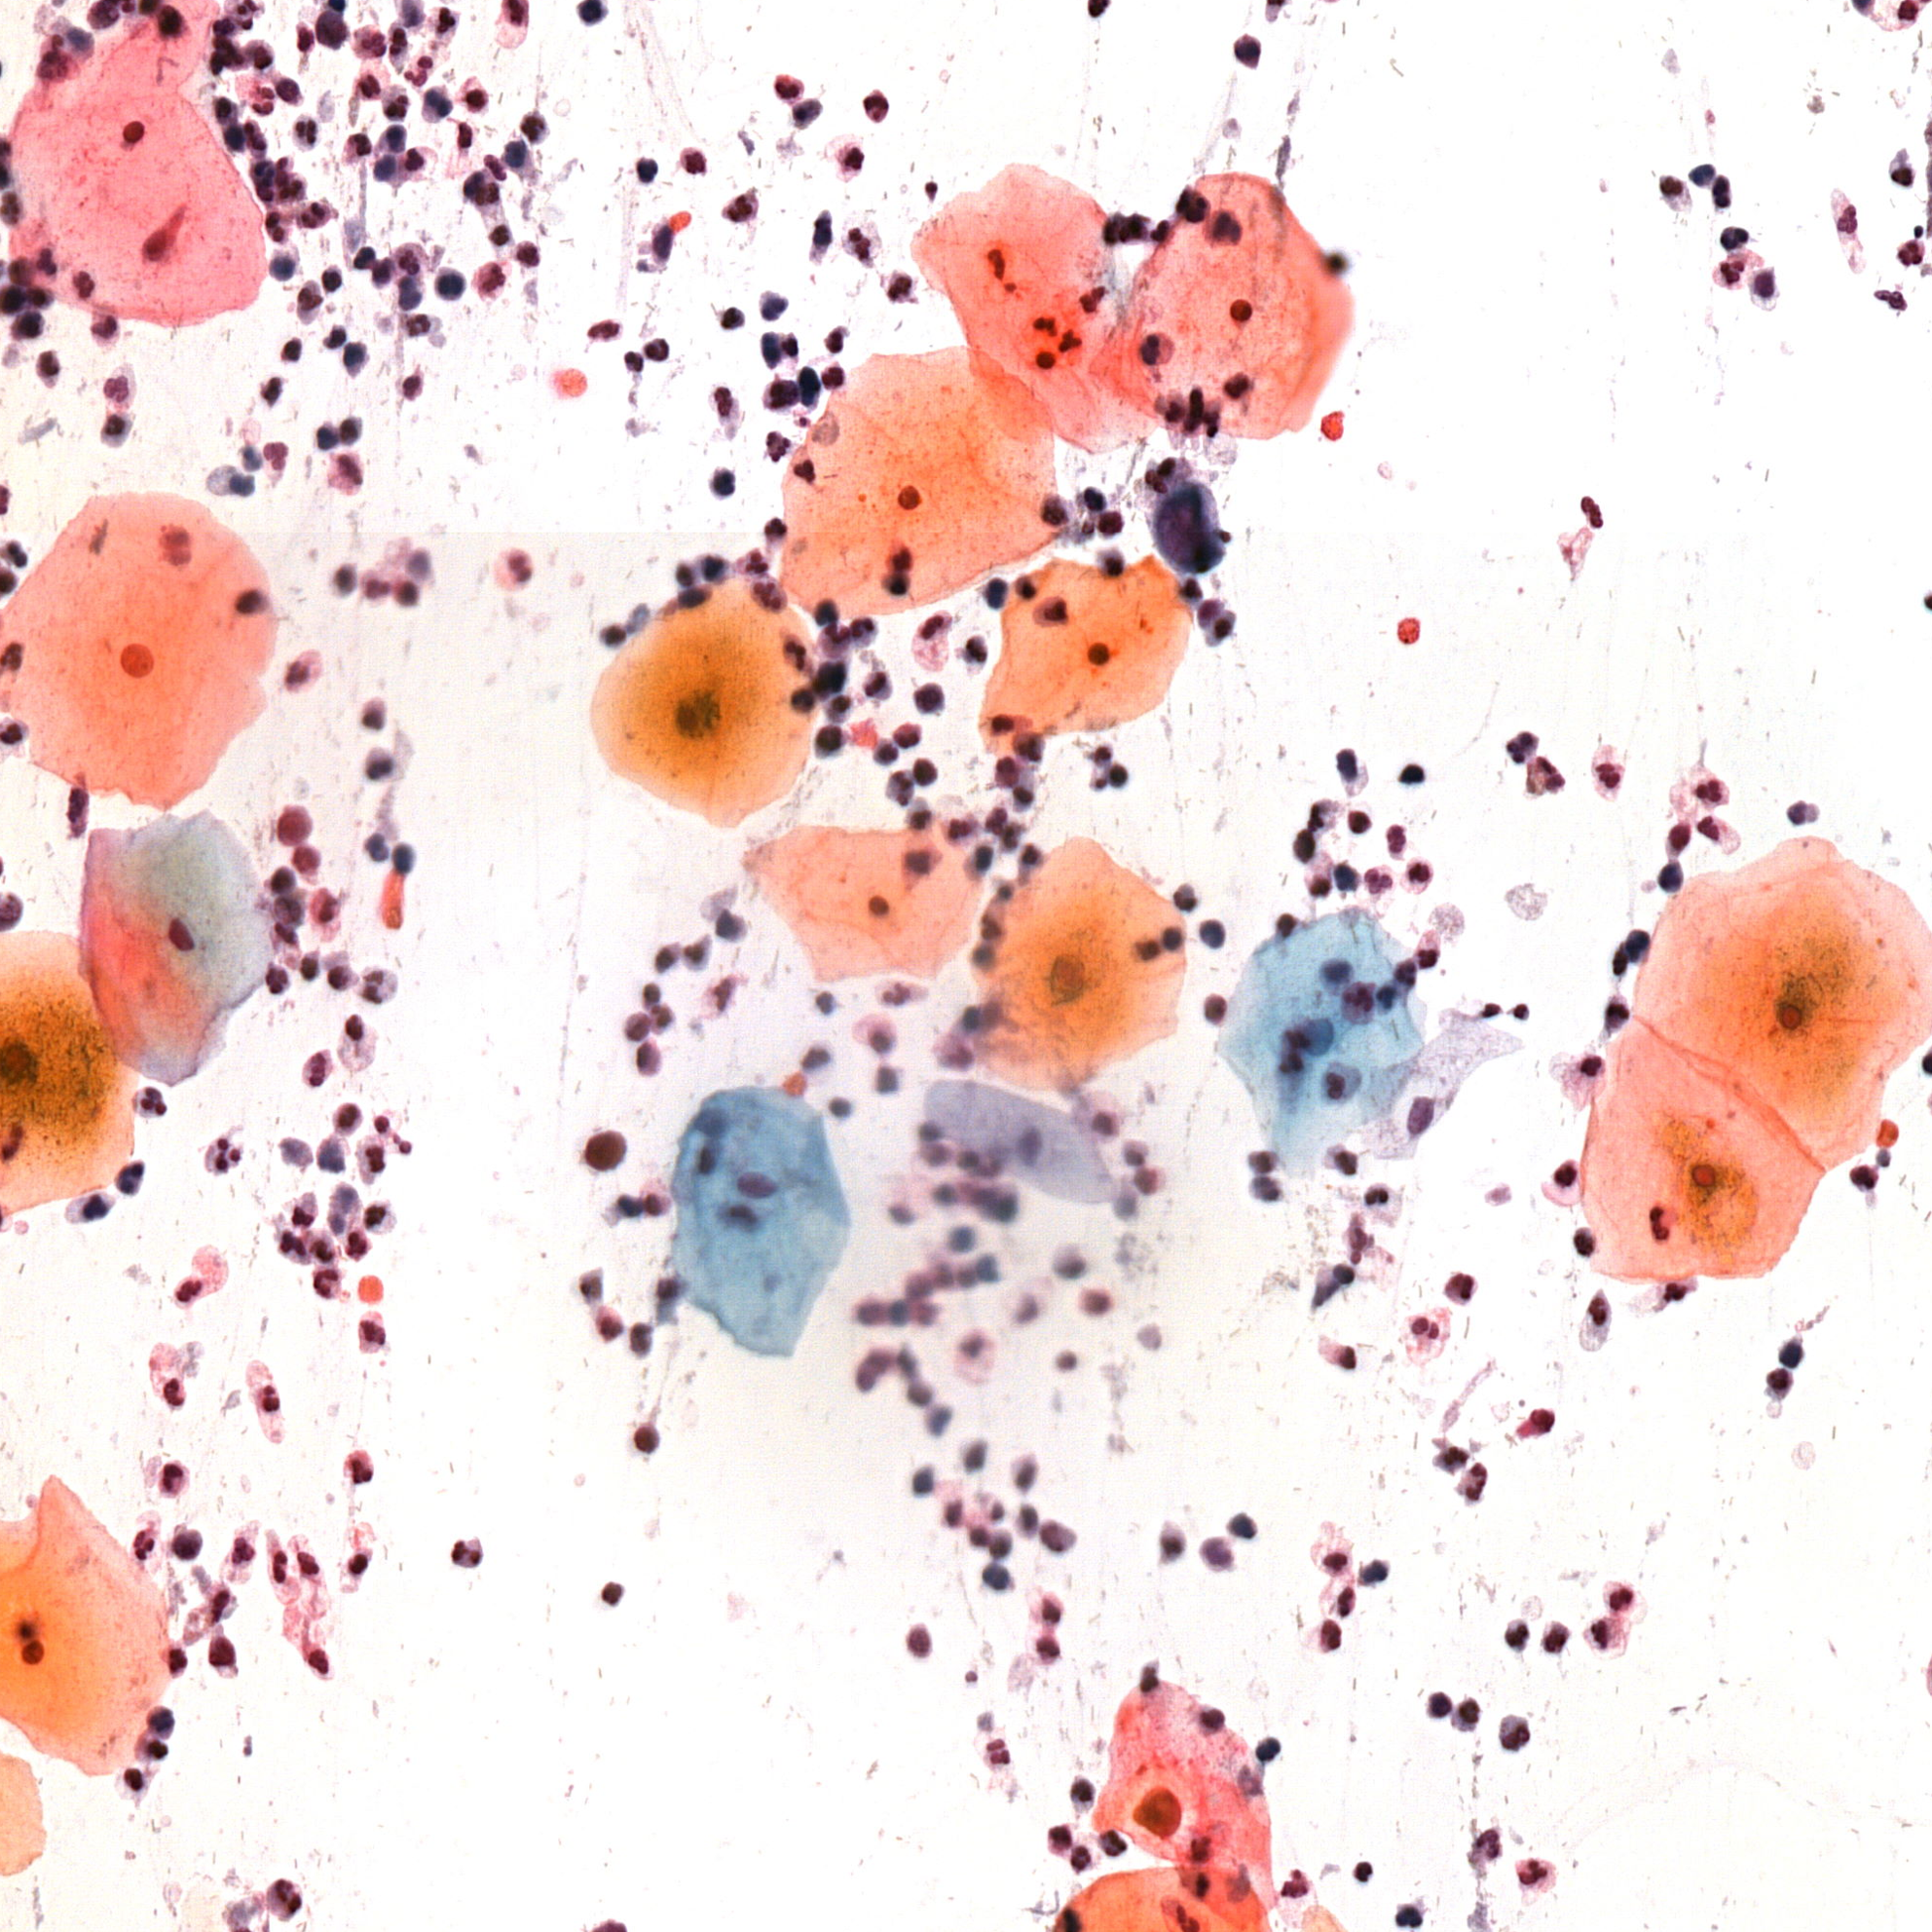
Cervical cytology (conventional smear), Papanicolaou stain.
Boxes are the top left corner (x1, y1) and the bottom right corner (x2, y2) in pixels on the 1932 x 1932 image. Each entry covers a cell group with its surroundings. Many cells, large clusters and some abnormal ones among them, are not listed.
Epithelial cell abnormality at x1=1007, y1=1576, x2=1393, y2=1932